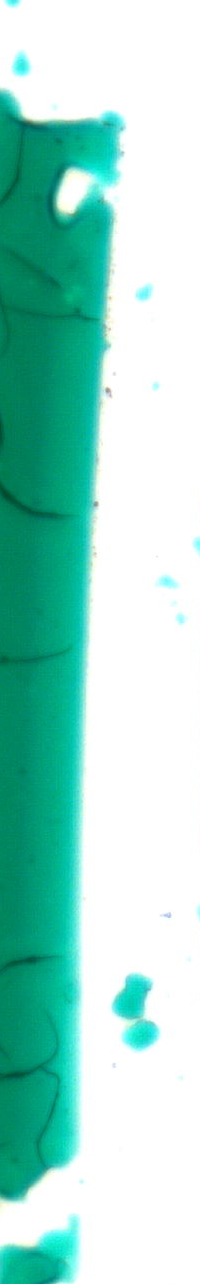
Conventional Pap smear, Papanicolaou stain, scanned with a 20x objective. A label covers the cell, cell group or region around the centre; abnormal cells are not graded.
Classified as not suitable for evaluation.